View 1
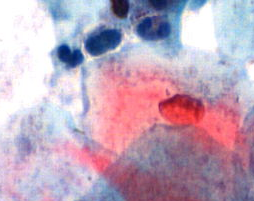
Digitized Pap smear, conventional preparation.
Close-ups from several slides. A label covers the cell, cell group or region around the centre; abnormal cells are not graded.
Normal cells (NILM).
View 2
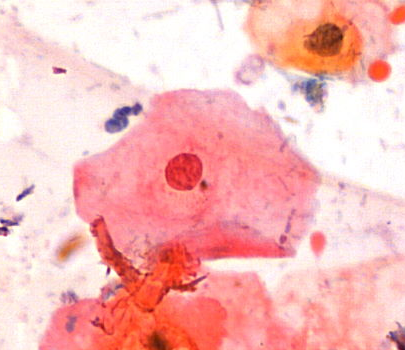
Normal cells (NILM).
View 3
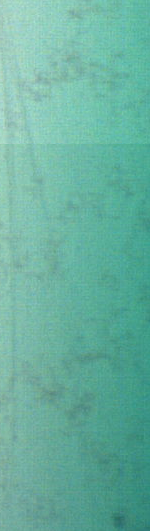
Not interpretable.
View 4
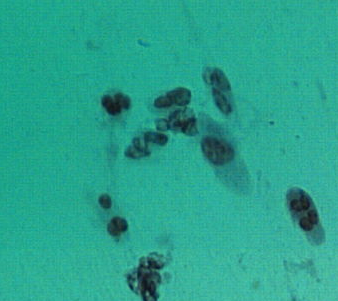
Seen here: normal cells (NILM).
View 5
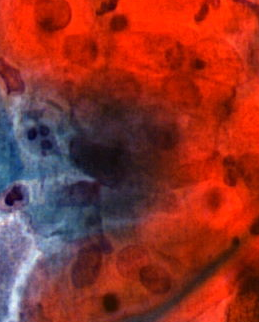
Not interpretable.